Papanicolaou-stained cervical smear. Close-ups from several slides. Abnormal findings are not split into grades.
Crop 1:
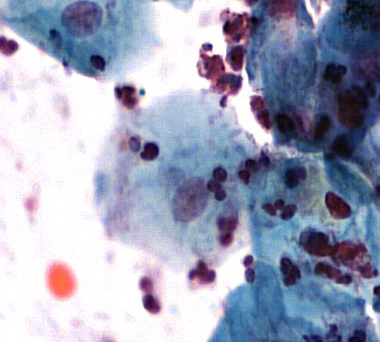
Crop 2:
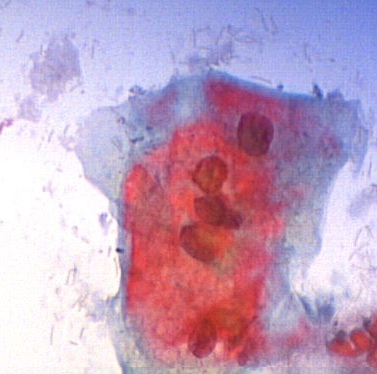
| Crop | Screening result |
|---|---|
| 1 | normal cells (NILM) |
| 2 | normal cells (NILM) |